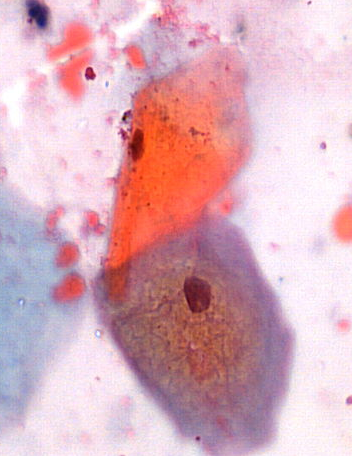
Conventional Pap smear, Papanicolaou stain, scanned with a 20x objective.
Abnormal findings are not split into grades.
Seen here: normal cells (NILM).